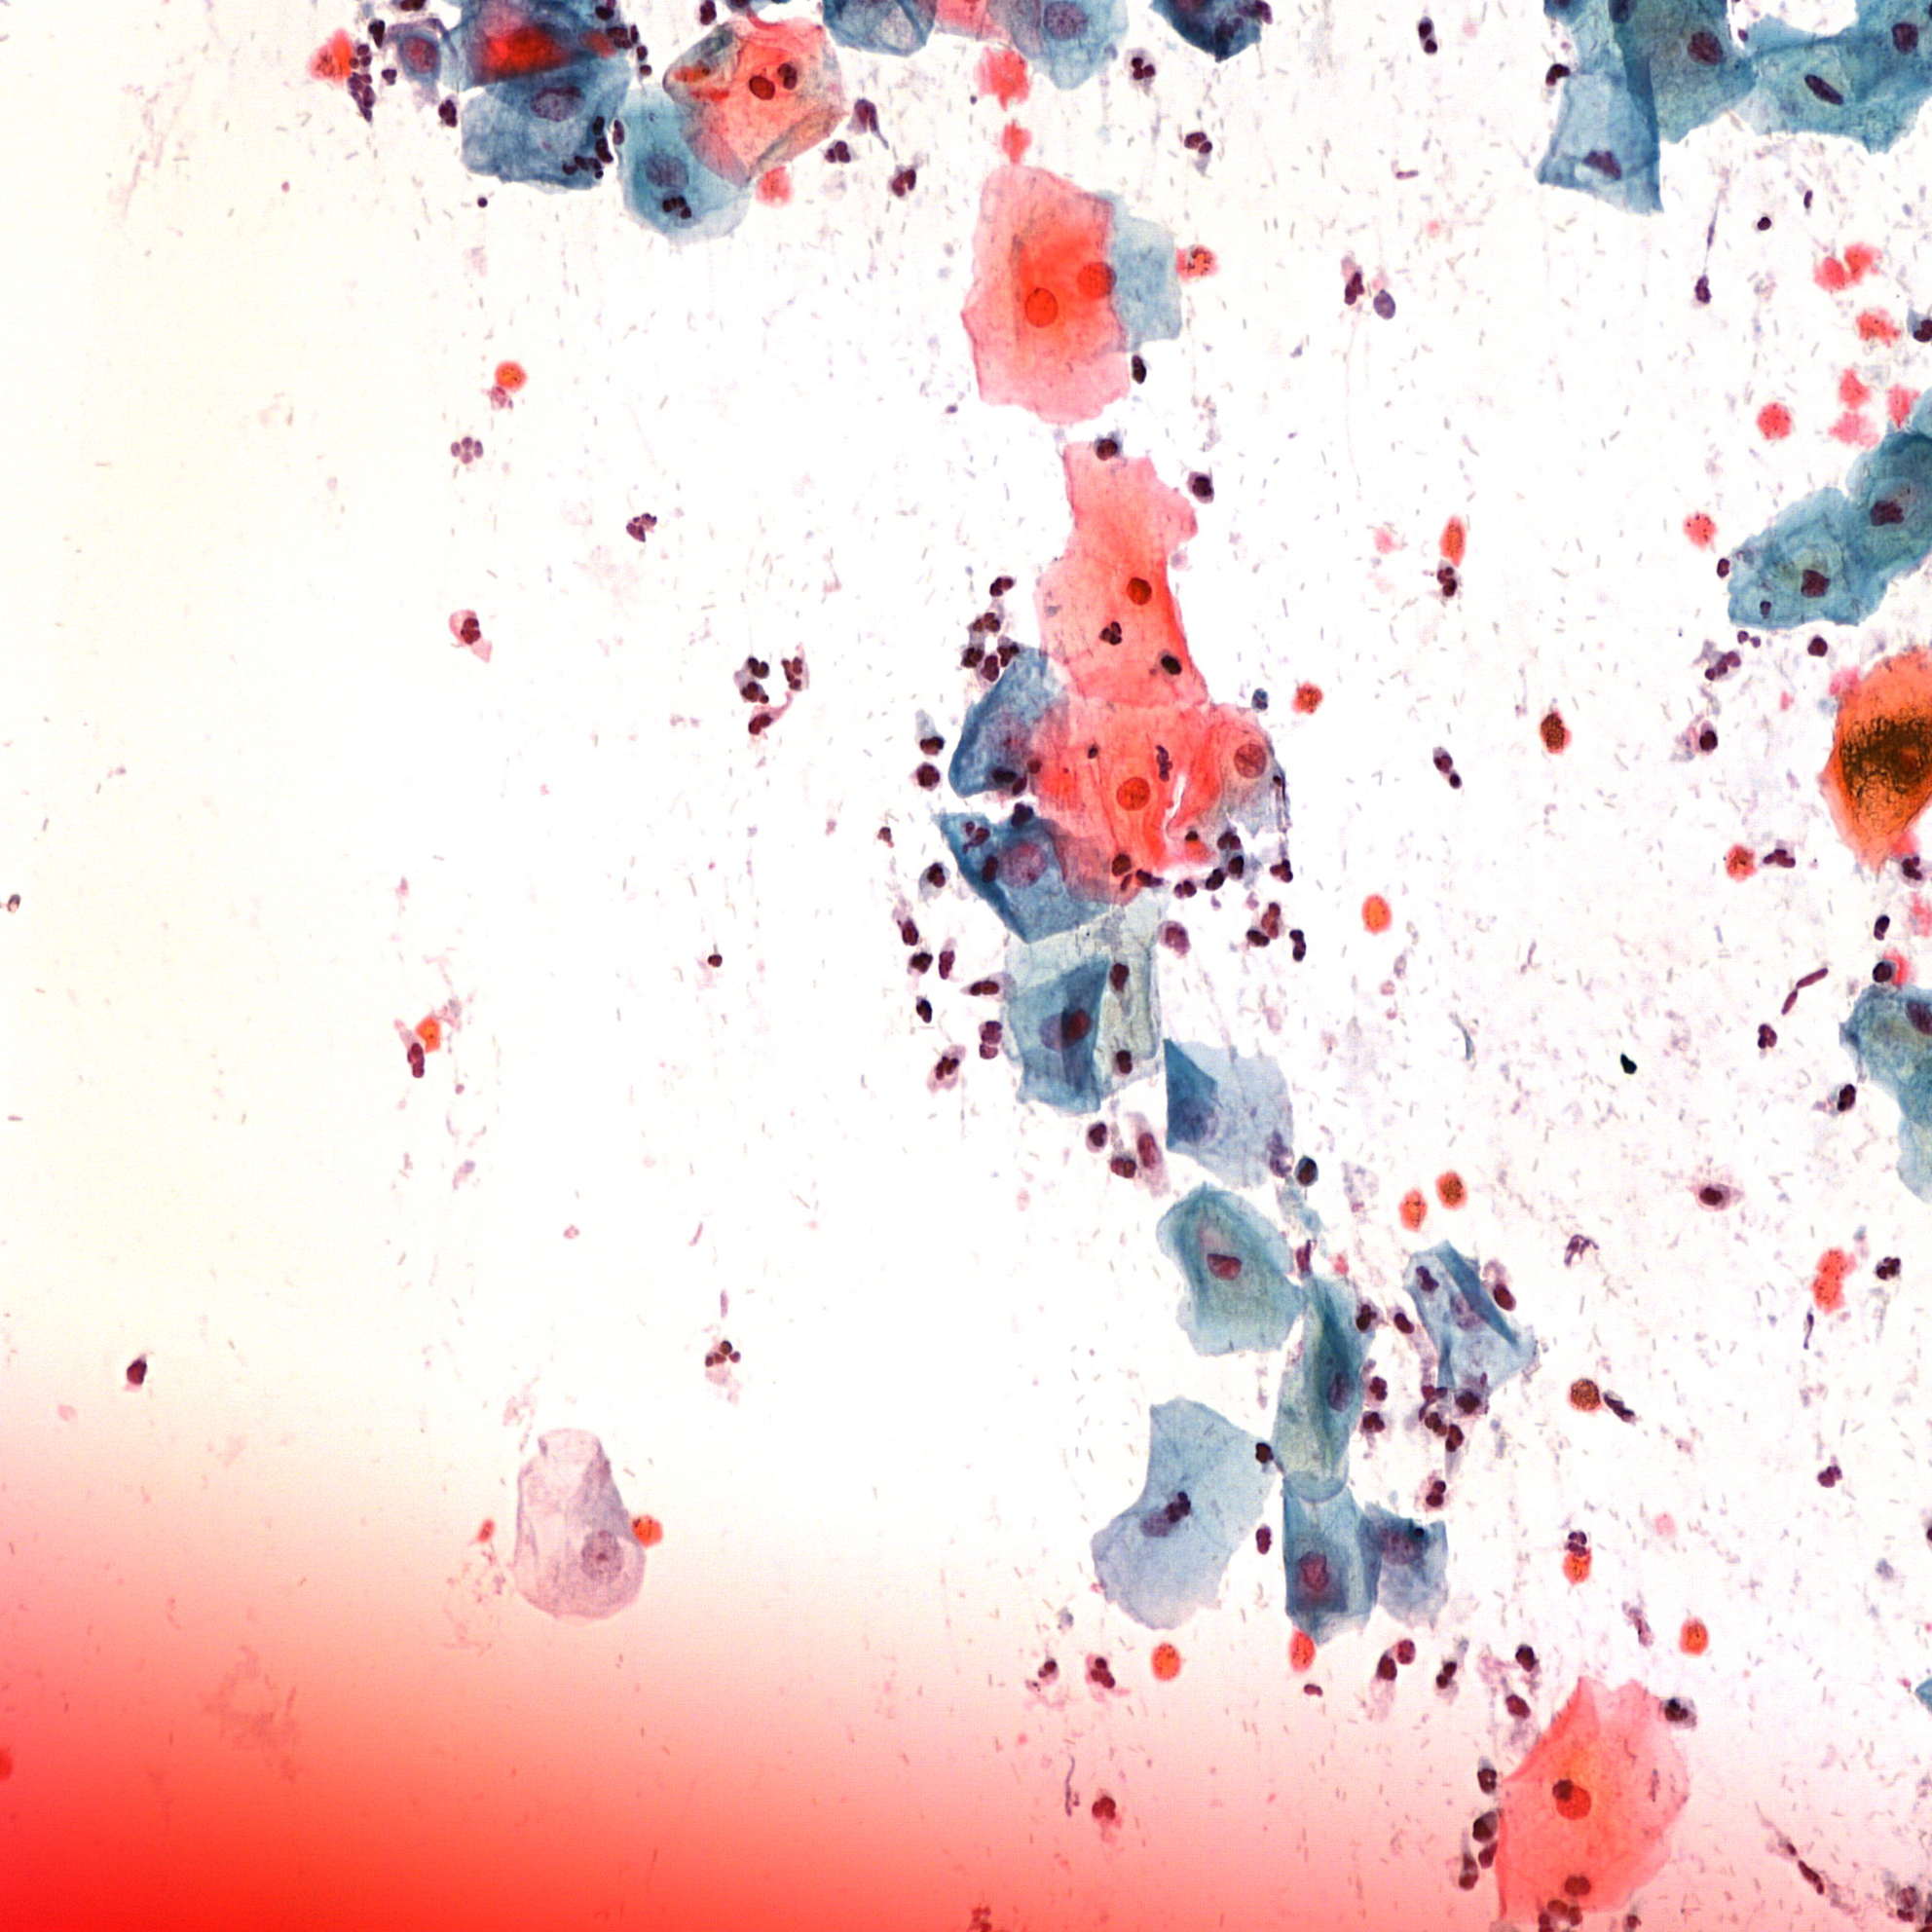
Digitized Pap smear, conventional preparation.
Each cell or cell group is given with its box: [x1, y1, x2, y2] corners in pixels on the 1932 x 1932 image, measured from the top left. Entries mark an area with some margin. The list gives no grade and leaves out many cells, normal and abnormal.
Epithelial cell abnormality at [922, 875, 1244, 1197]